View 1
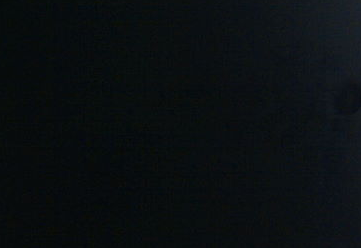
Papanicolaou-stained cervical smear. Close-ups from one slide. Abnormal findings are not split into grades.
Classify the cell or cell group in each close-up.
Seen here: not suitable for evaluation.
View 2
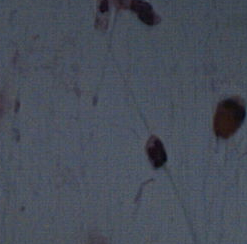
Seen here: not suitable for evaluation.
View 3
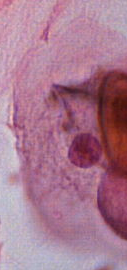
Not suitable for evaluation.
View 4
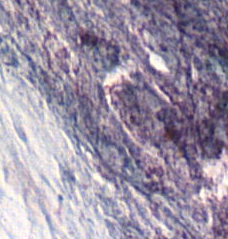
Interpretation: not suitable for evaluation.
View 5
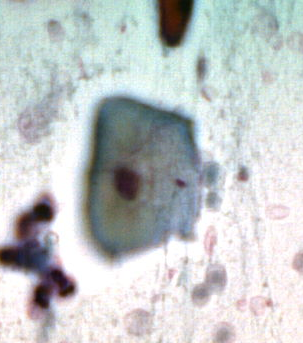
Seen here: not suitable for evaluation.
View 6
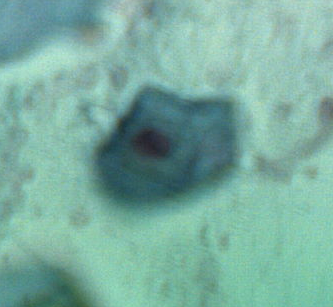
Read as not suitable for evaluation.
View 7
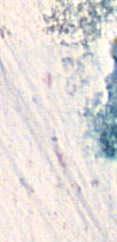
Read as not suitable for evaluation.
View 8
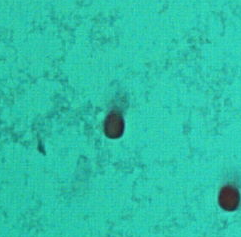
Interpretation: not suitable for evaluation.